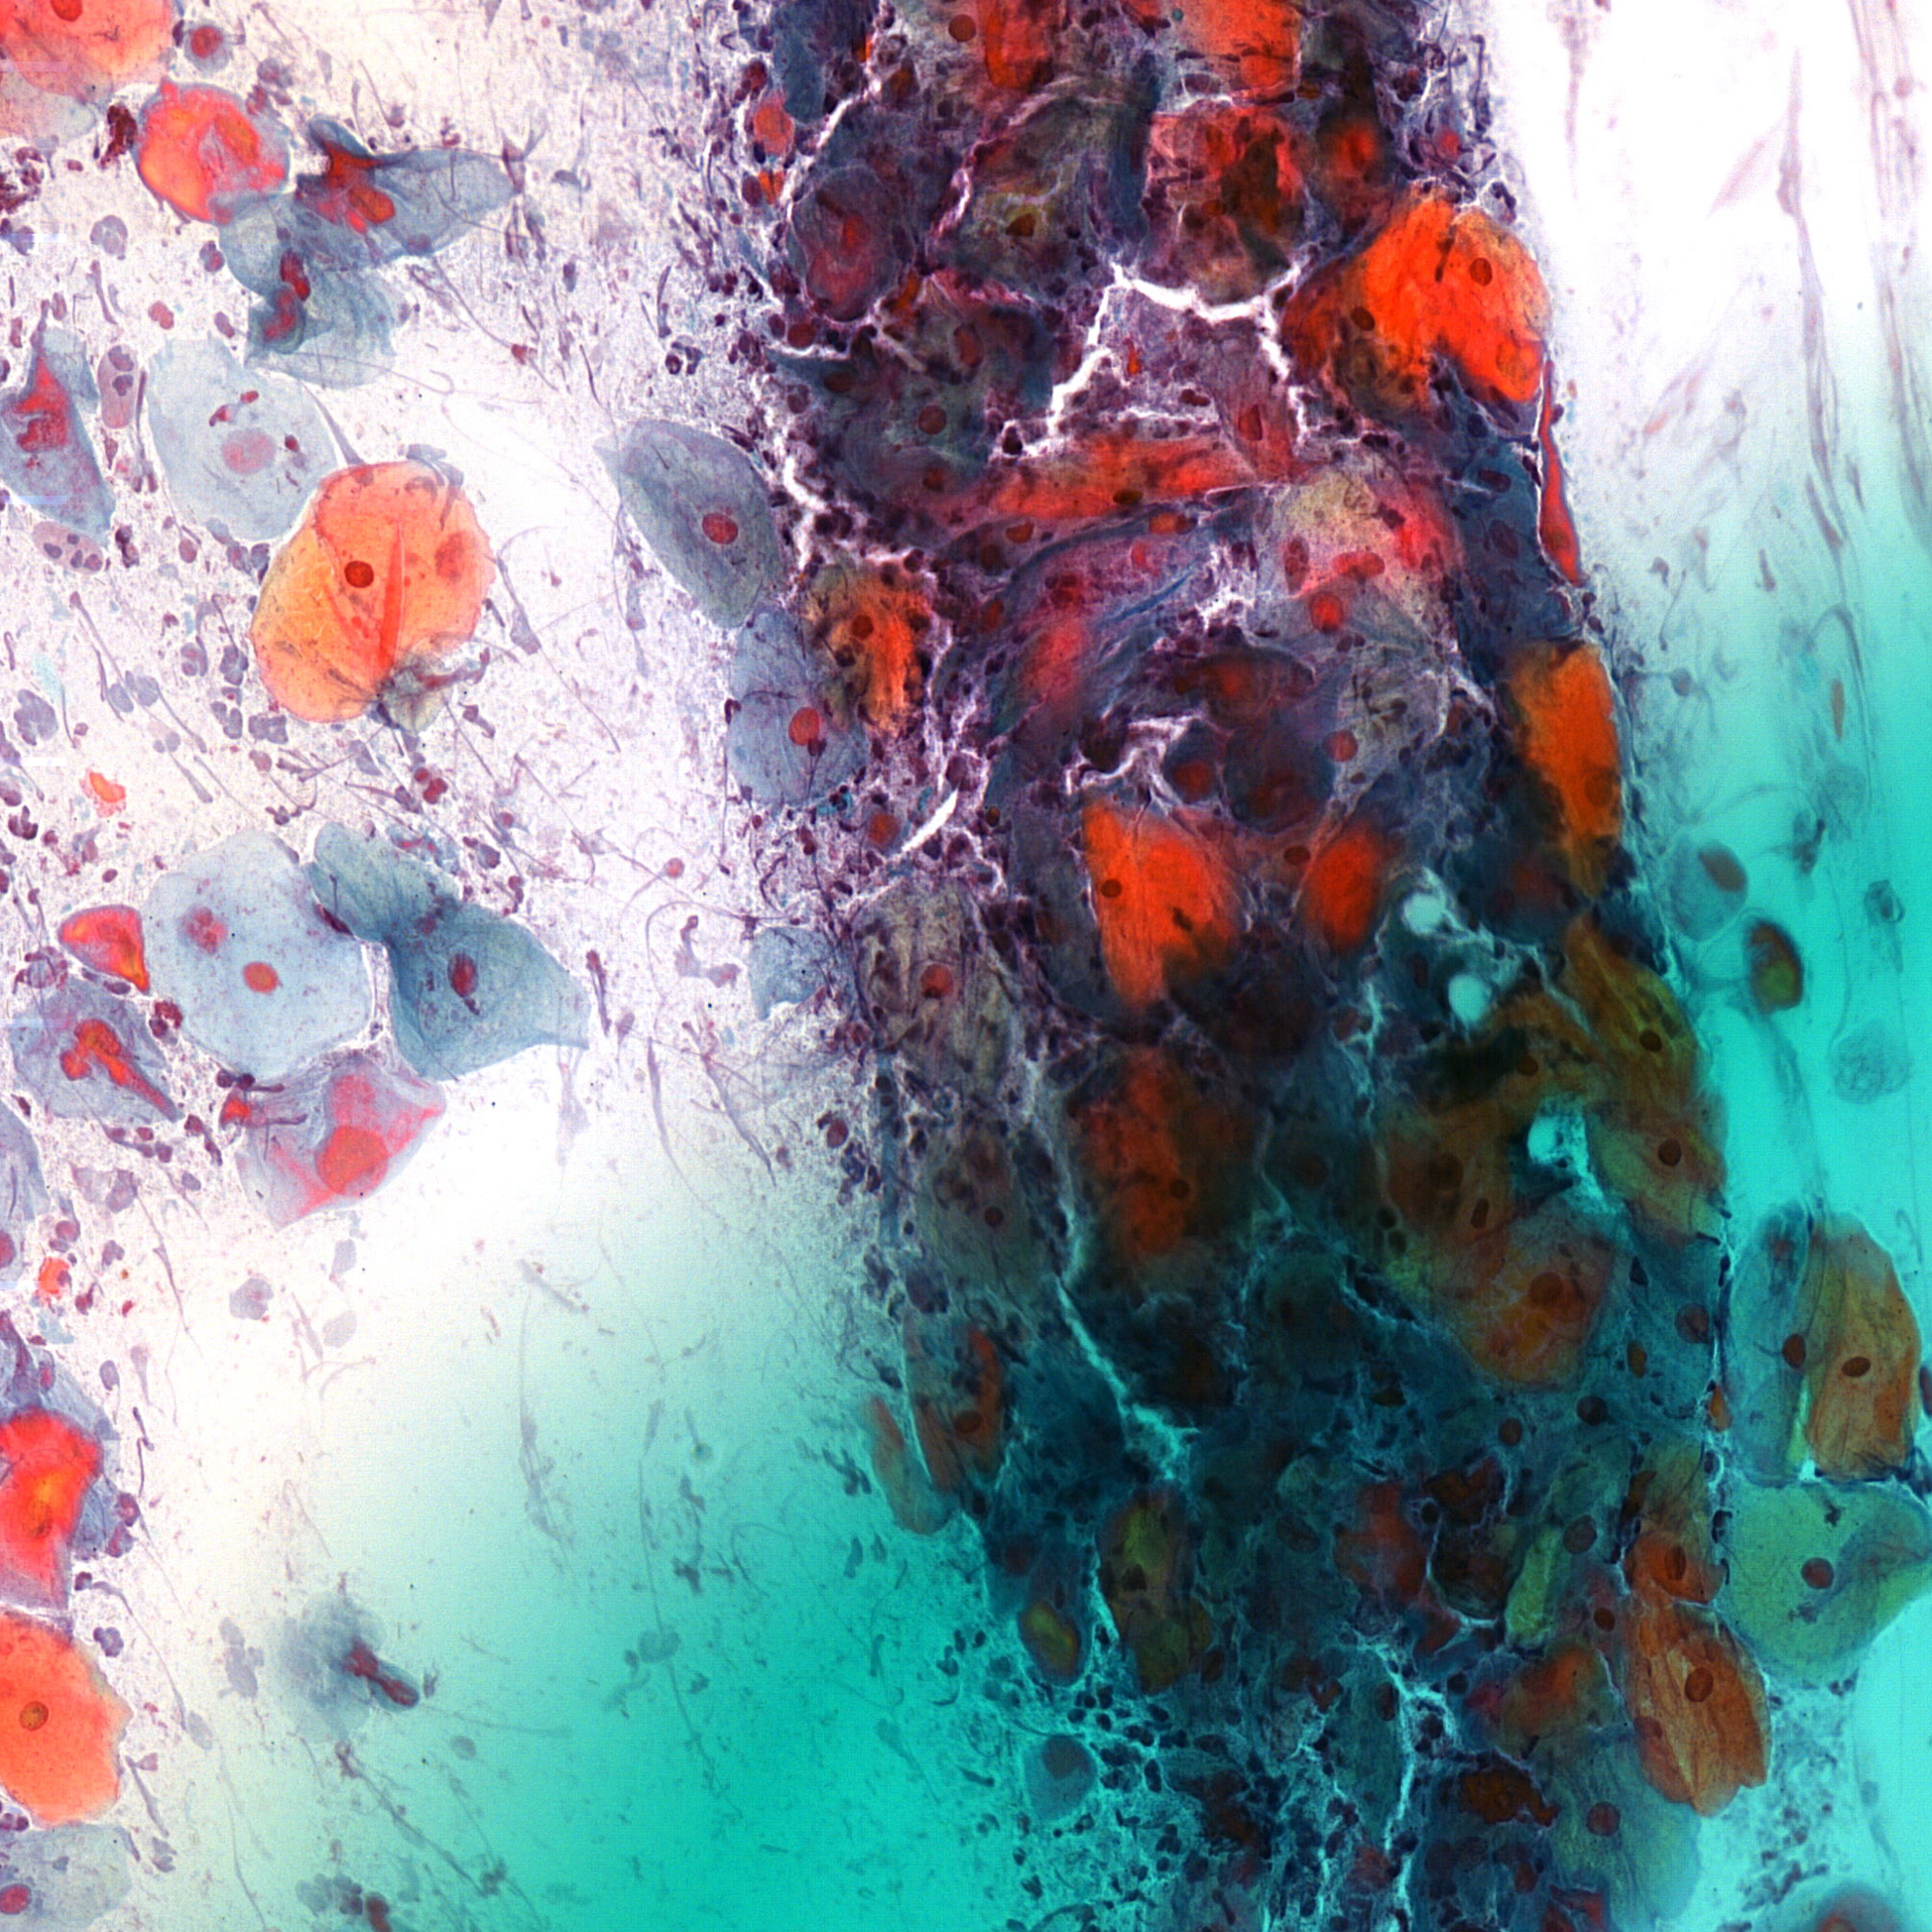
Digitized Pap smear, conventional preparation.
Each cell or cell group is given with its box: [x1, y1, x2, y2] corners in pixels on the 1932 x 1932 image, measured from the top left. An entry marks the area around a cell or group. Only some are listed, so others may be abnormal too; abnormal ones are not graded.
Normal cells (NILM) at [520, 333, 881, 709]
Normal cells (NILM) at [0, 1733, 217, 1932]